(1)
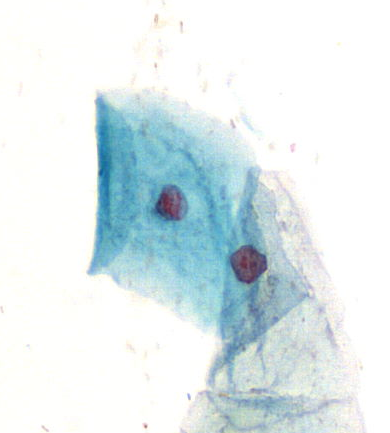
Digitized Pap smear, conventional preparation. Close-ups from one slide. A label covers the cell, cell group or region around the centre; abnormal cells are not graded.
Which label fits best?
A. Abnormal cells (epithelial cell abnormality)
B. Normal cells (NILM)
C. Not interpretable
B. Normal cells (NILM)
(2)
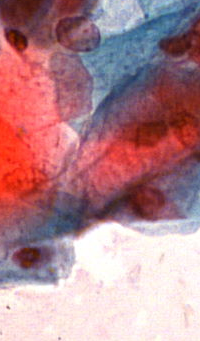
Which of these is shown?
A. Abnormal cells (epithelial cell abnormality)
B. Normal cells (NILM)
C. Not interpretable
B. Normal cells (NILM)
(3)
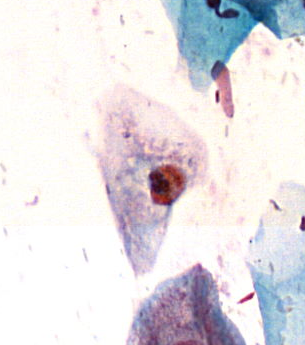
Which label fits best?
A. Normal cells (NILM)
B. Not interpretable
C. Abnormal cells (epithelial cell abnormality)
A. Normal cells (NILM)